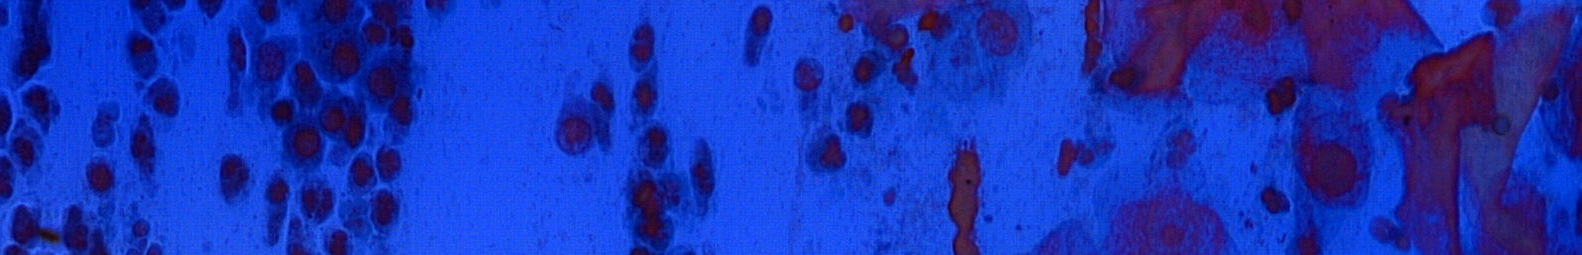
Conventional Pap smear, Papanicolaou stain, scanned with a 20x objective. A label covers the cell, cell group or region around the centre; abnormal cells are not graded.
Screening result: not interpretable